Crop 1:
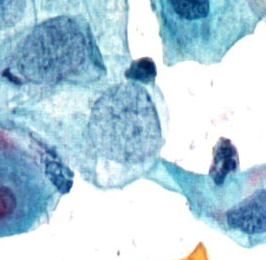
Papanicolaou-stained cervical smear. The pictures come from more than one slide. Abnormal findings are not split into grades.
Screening result: abnormal cells (epithelial cell abnormality)
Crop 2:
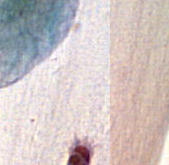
Screening result: unsuitable for assessment
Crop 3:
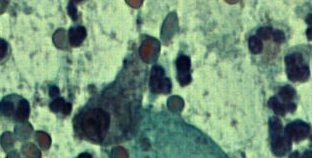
Screening result: unsuitable for assessment
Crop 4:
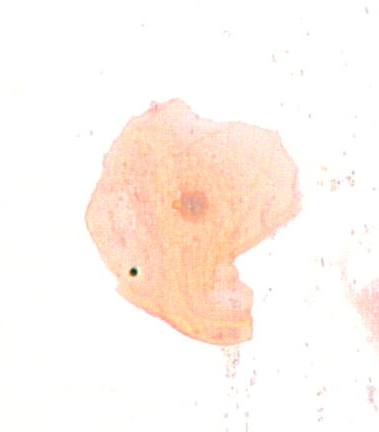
Screening result: no epithelial abnormality (NILM)